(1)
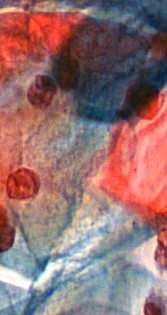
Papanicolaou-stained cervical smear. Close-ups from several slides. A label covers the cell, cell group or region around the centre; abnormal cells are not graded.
Screening result: normal cells (NILM)
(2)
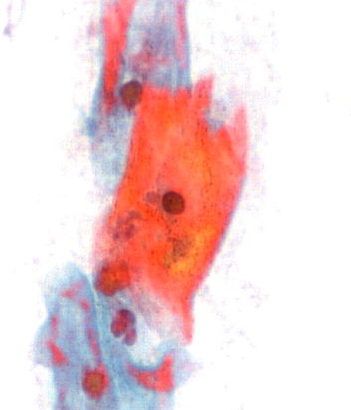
Screening result: normal cells (NILM)
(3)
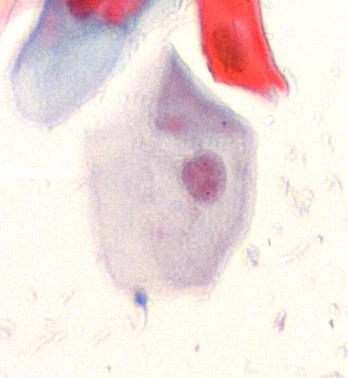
Screening result: unsuitable for assessment
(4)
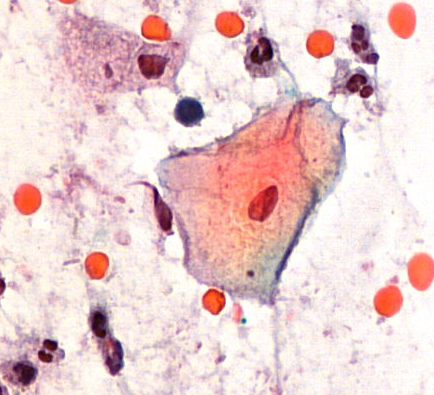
Screening result: normal cells (NILM)
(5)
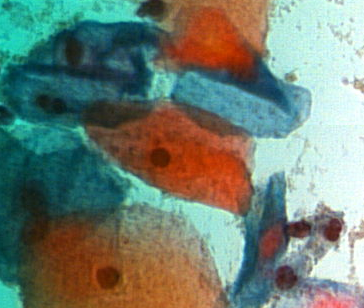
Screening result: normal cells (NILM)
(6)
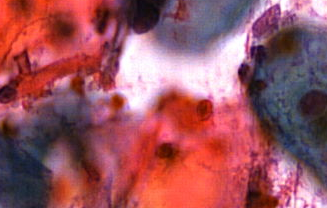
Screening result: unsuitable for assessment
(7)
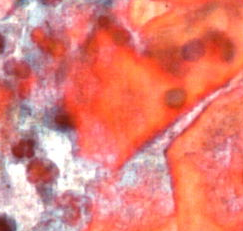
Screening result: normal cells (NILM)
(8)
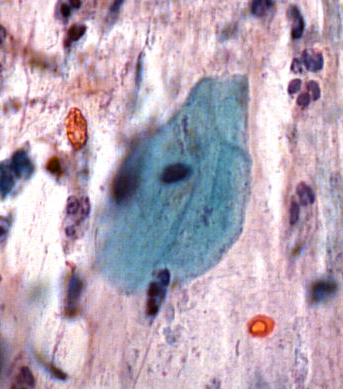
Screening result: normal cells (NILM)